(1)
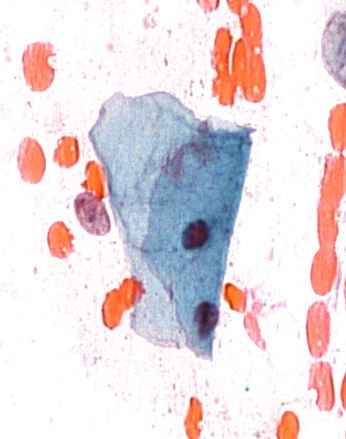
Conventional Pap smear, Papanicolaou stain, scanned with a 20x objective.
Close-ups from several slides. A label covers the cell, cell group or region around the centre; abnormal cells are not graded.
{"screening_result": "normal cells (NILM)"}
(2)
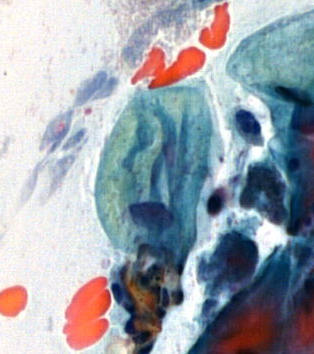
{"screening_result": "normal cells (NILM)"}
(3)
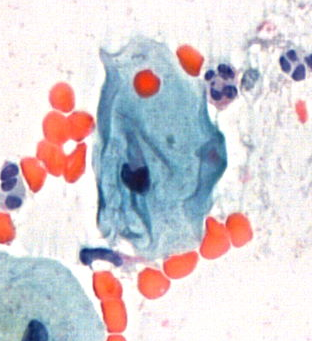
{"screening_result": "normal cells (NILM)"}
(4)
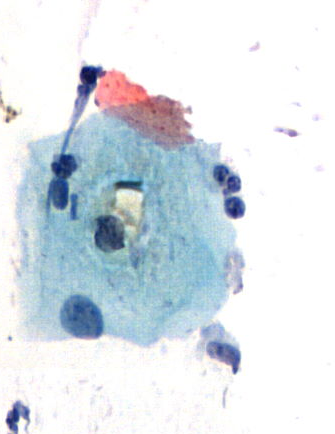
{"screening_result": "not interpretable"}
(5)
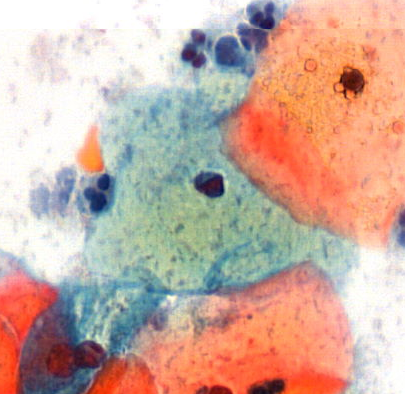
{"screening_result": "normal cells (NILM)"}